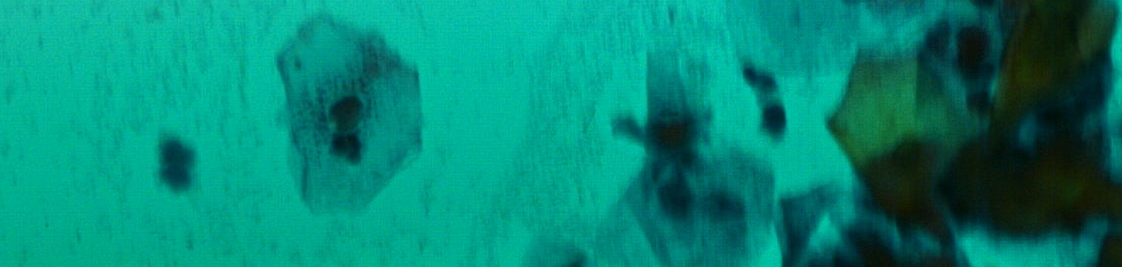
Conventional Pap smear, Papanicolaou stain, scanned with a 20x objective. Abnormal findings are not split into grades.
Seen here: no epithelial abnormality (NILM).